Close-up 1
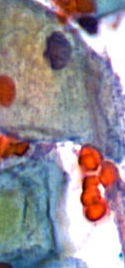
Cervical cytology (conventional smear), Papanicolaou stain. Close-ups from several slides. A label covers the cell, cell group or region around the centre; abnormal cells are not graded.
{"screening_result": "normal cells (NILM)"}
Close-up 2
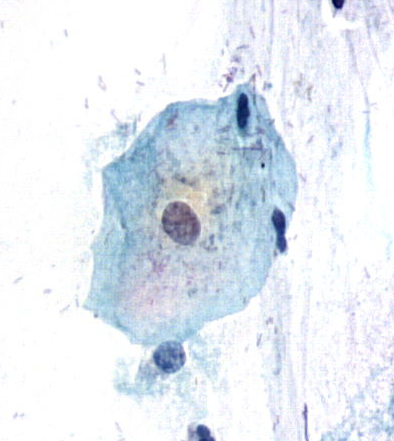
{"screening_result": "normal cells (NILM)"}